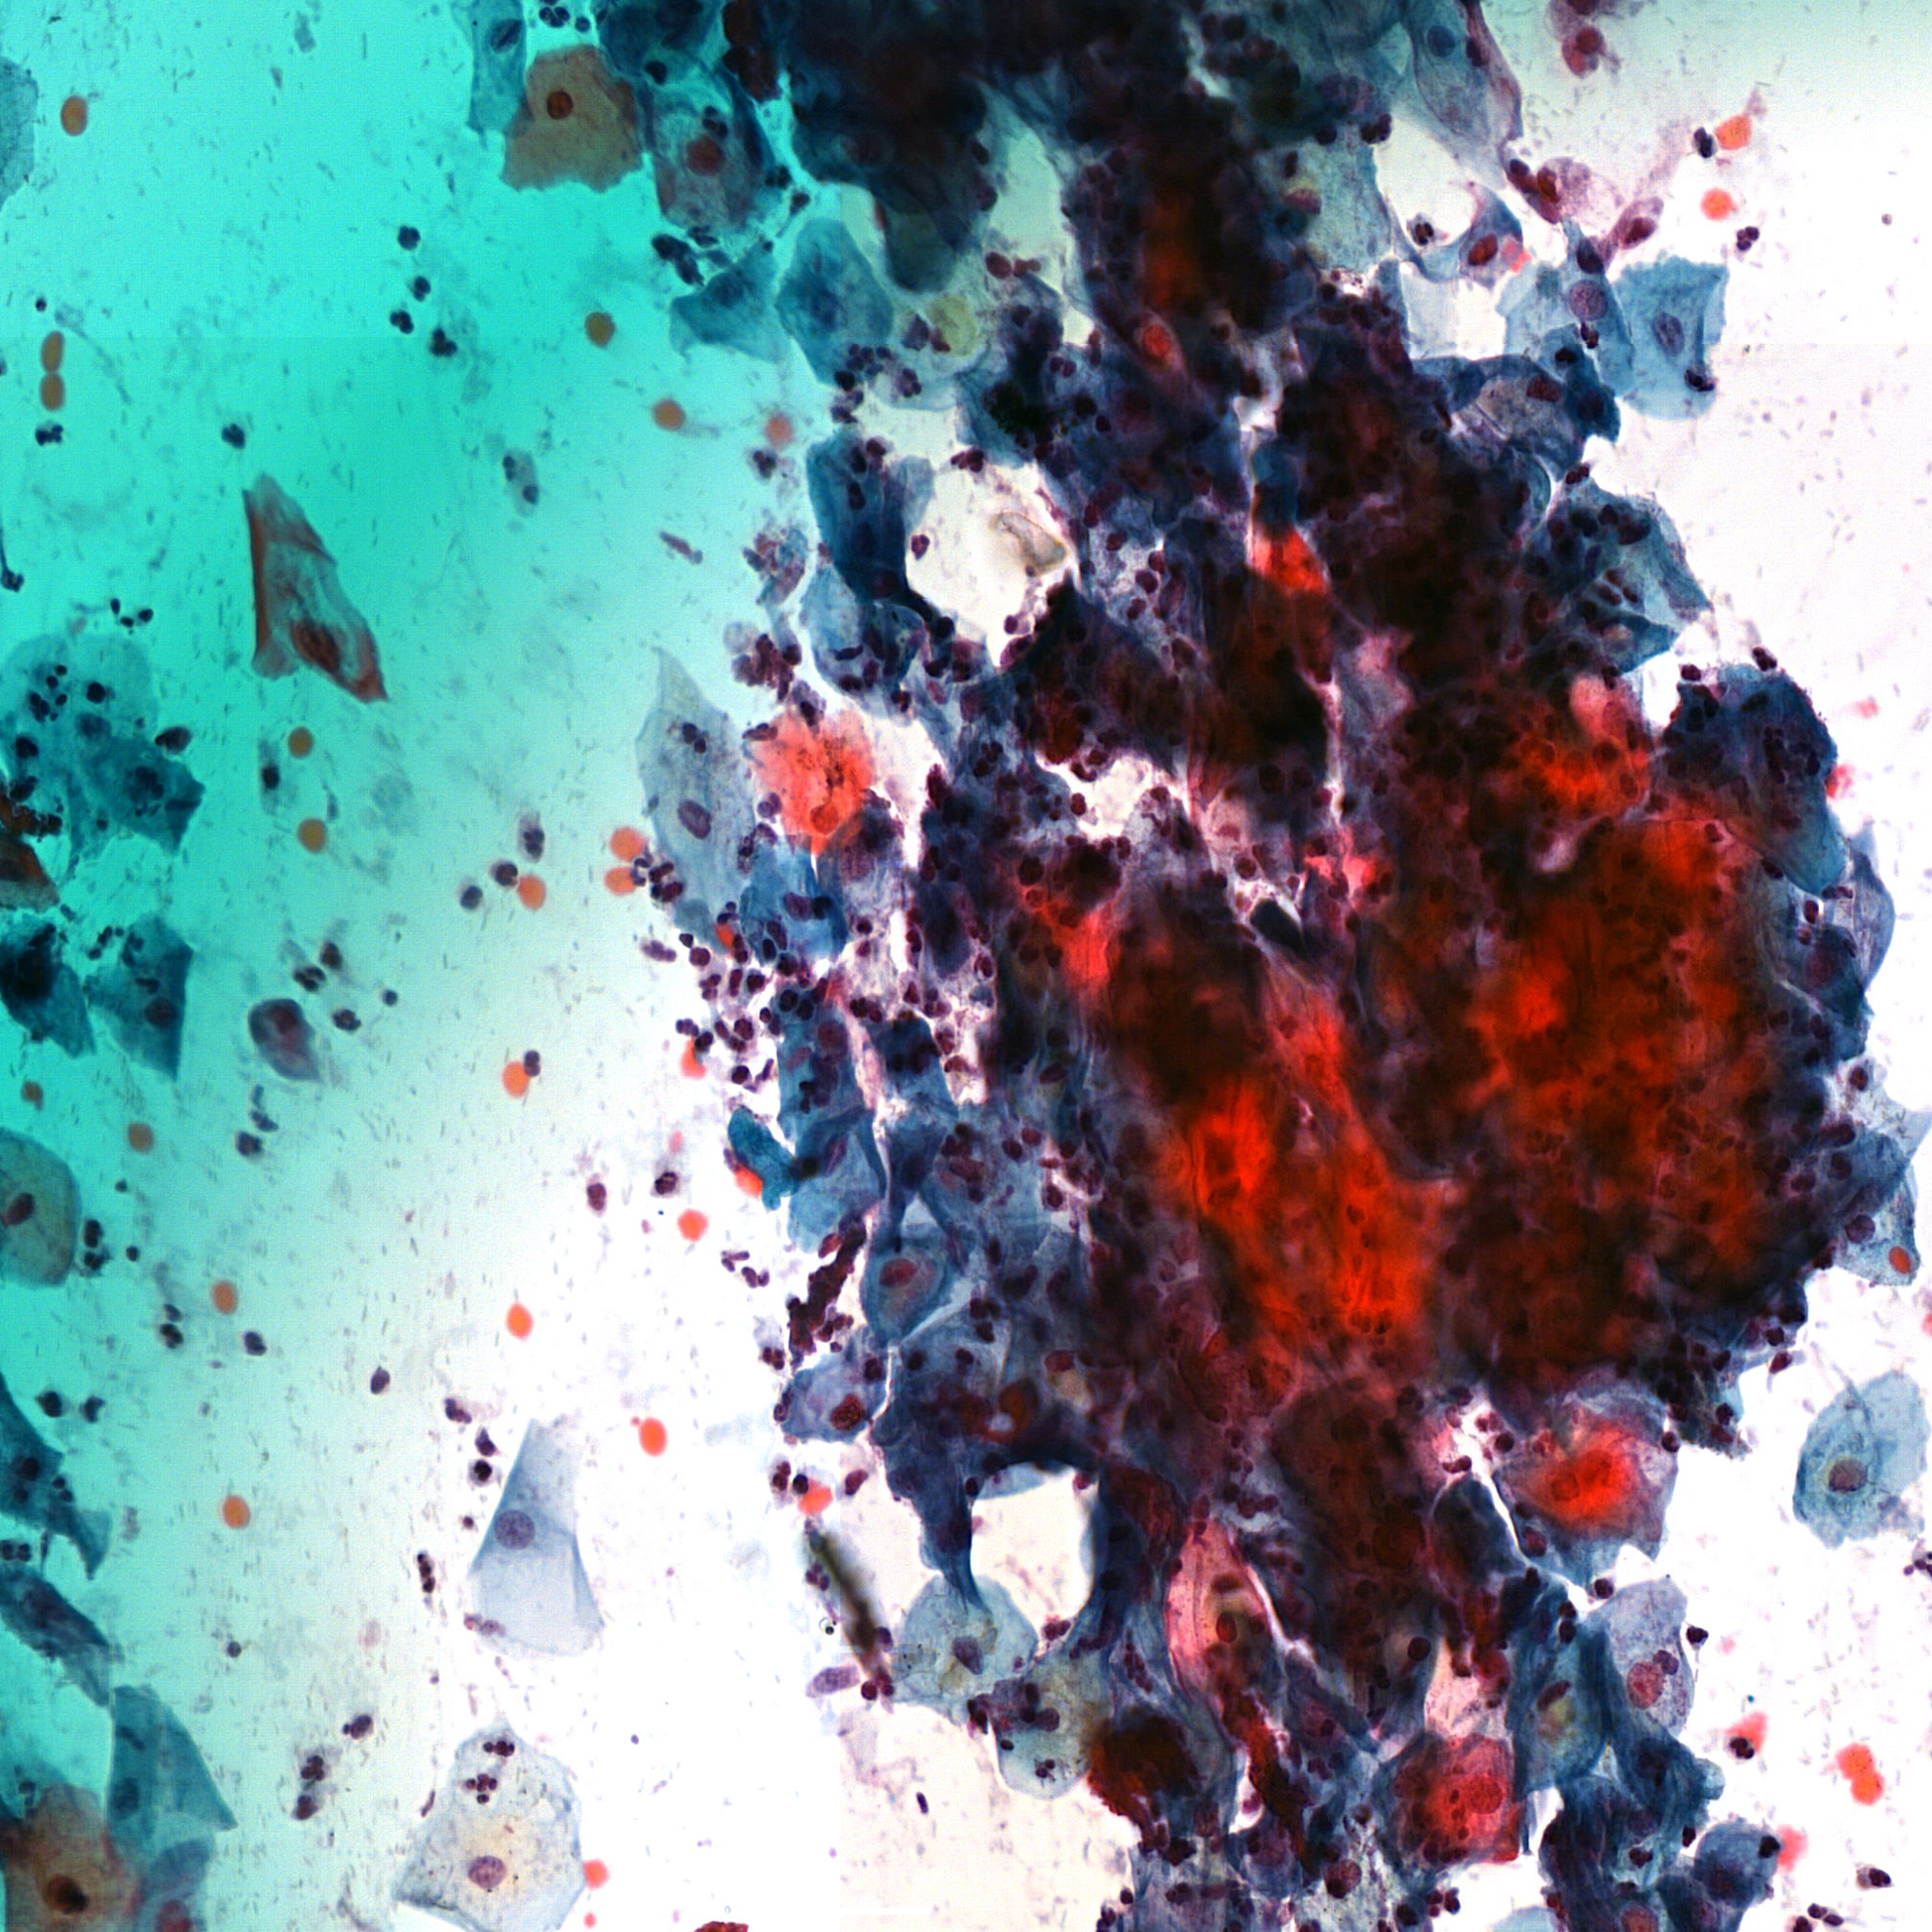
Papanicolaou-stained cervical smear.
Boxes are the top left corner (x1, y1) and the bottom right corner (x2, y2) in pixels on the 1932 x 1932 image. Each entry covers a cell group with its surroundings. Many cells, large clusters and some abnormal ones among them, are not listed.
- x1=1433, y1=168, x2=1820, y2=537: normal cells (NILM)
- x1=384, y1=1346, x2=689, y2=1742: normal cells (NILM)
- x1=786, y1=1486, x2=1148, y2=1813: unsuitable for assessment
- x1=1459, y1=1498, x2=1778, y2=1841: abnormal epithelial cells